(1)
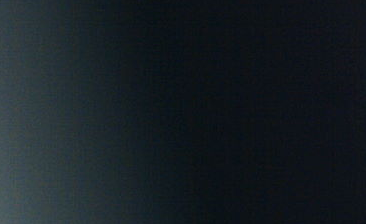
Conventional Pap smear, Papanicolaou stain, scanned with a 20x objective.
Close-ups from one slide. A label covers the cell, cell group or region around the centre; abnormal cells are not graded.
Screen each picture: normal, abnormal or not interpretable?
Interpretation: not suitable for evaluation.
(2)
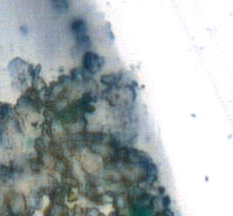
Read as not suitable for evaluation.
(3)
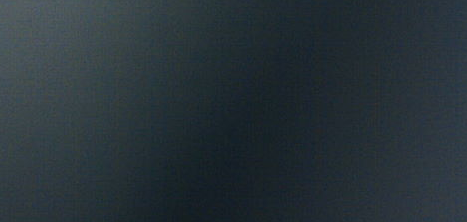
Interpretation: not suitable for evaluation.
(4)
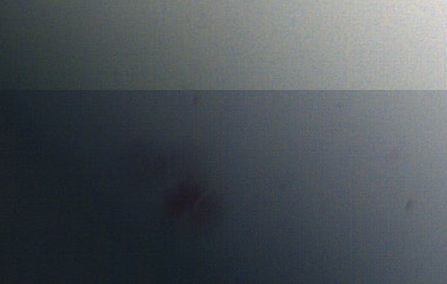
Classified as not suitable for evaluation.
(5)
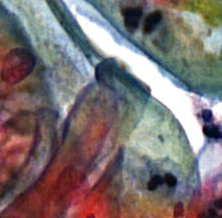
Interpretation: not suitable for evaluation.